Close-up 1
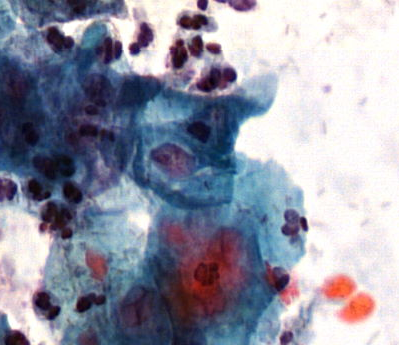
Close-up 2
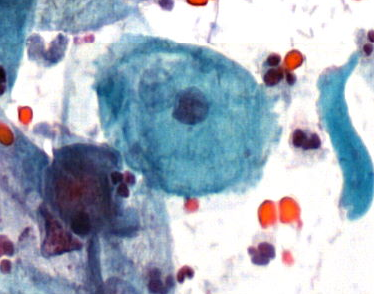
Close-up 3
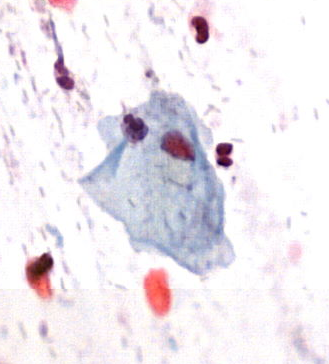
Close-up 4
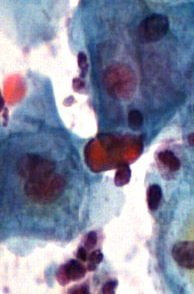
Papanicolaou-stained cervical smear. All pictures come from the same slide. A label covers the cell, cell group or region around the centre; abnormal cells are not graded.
Close-up 1: abnormal epithelial cells
Close-up 2: normal, NILM
Close-up 3: normal, NILM
Close-up 4: abnormal epithelial cells